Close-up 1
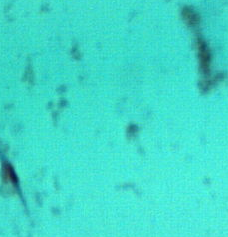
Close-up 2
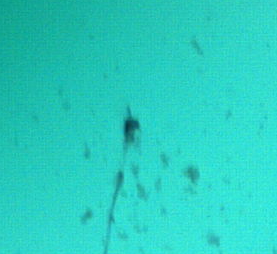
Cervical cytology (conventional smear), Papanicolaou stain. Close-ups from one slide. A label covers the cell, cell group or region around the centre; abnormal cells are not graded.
{"close-up_1": "not interpretable", "close-up_2": "not interpretable"}